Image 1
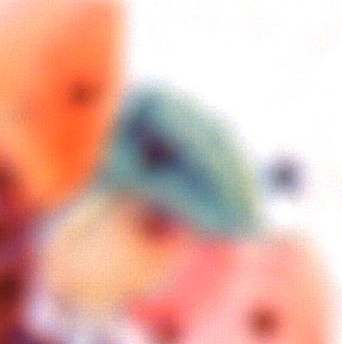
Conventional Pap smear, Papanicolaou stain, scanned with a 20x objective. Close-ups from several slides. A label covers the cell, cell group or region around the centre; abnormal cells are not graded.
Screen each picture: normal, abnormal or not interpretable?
Not suitable for evaluation.
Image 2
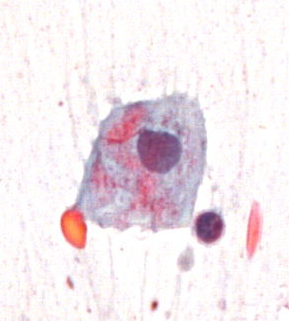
Seen here: abnormal cells (epithelial cell abnormality).
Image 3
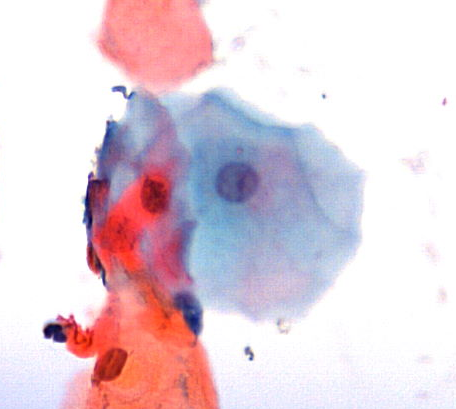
Read as negative for intraepithelial lesion or malignancy (NILM).
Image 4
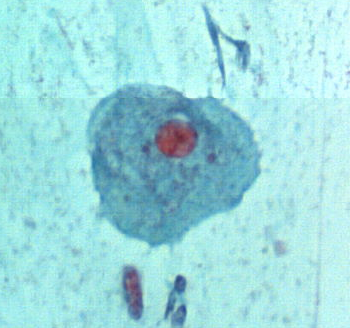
Interpretation: negative for intraepithelial lesion or malignancy (NILM).
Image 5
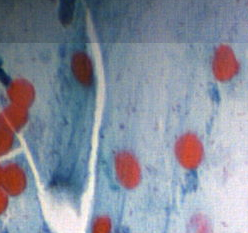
Classified as not suitable for evaluation.